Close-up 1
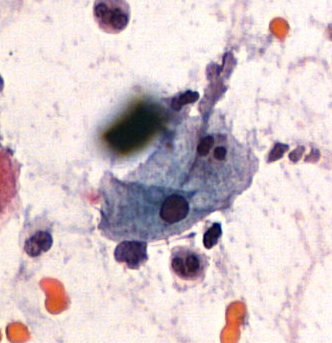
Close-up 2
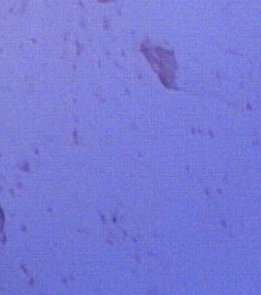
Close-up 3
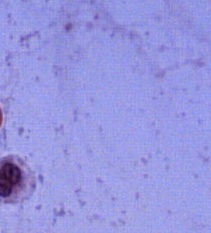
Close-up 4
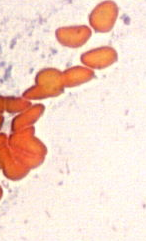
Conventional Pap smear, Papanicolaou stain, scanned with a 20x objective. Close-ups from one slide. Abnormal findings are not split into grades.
Close-up 1: normal cells (NILM)
Close-up 2: unsuitable for assessment
Close-up 3: unsuitable for assessment
Close-up 4: unsuitable for assessment